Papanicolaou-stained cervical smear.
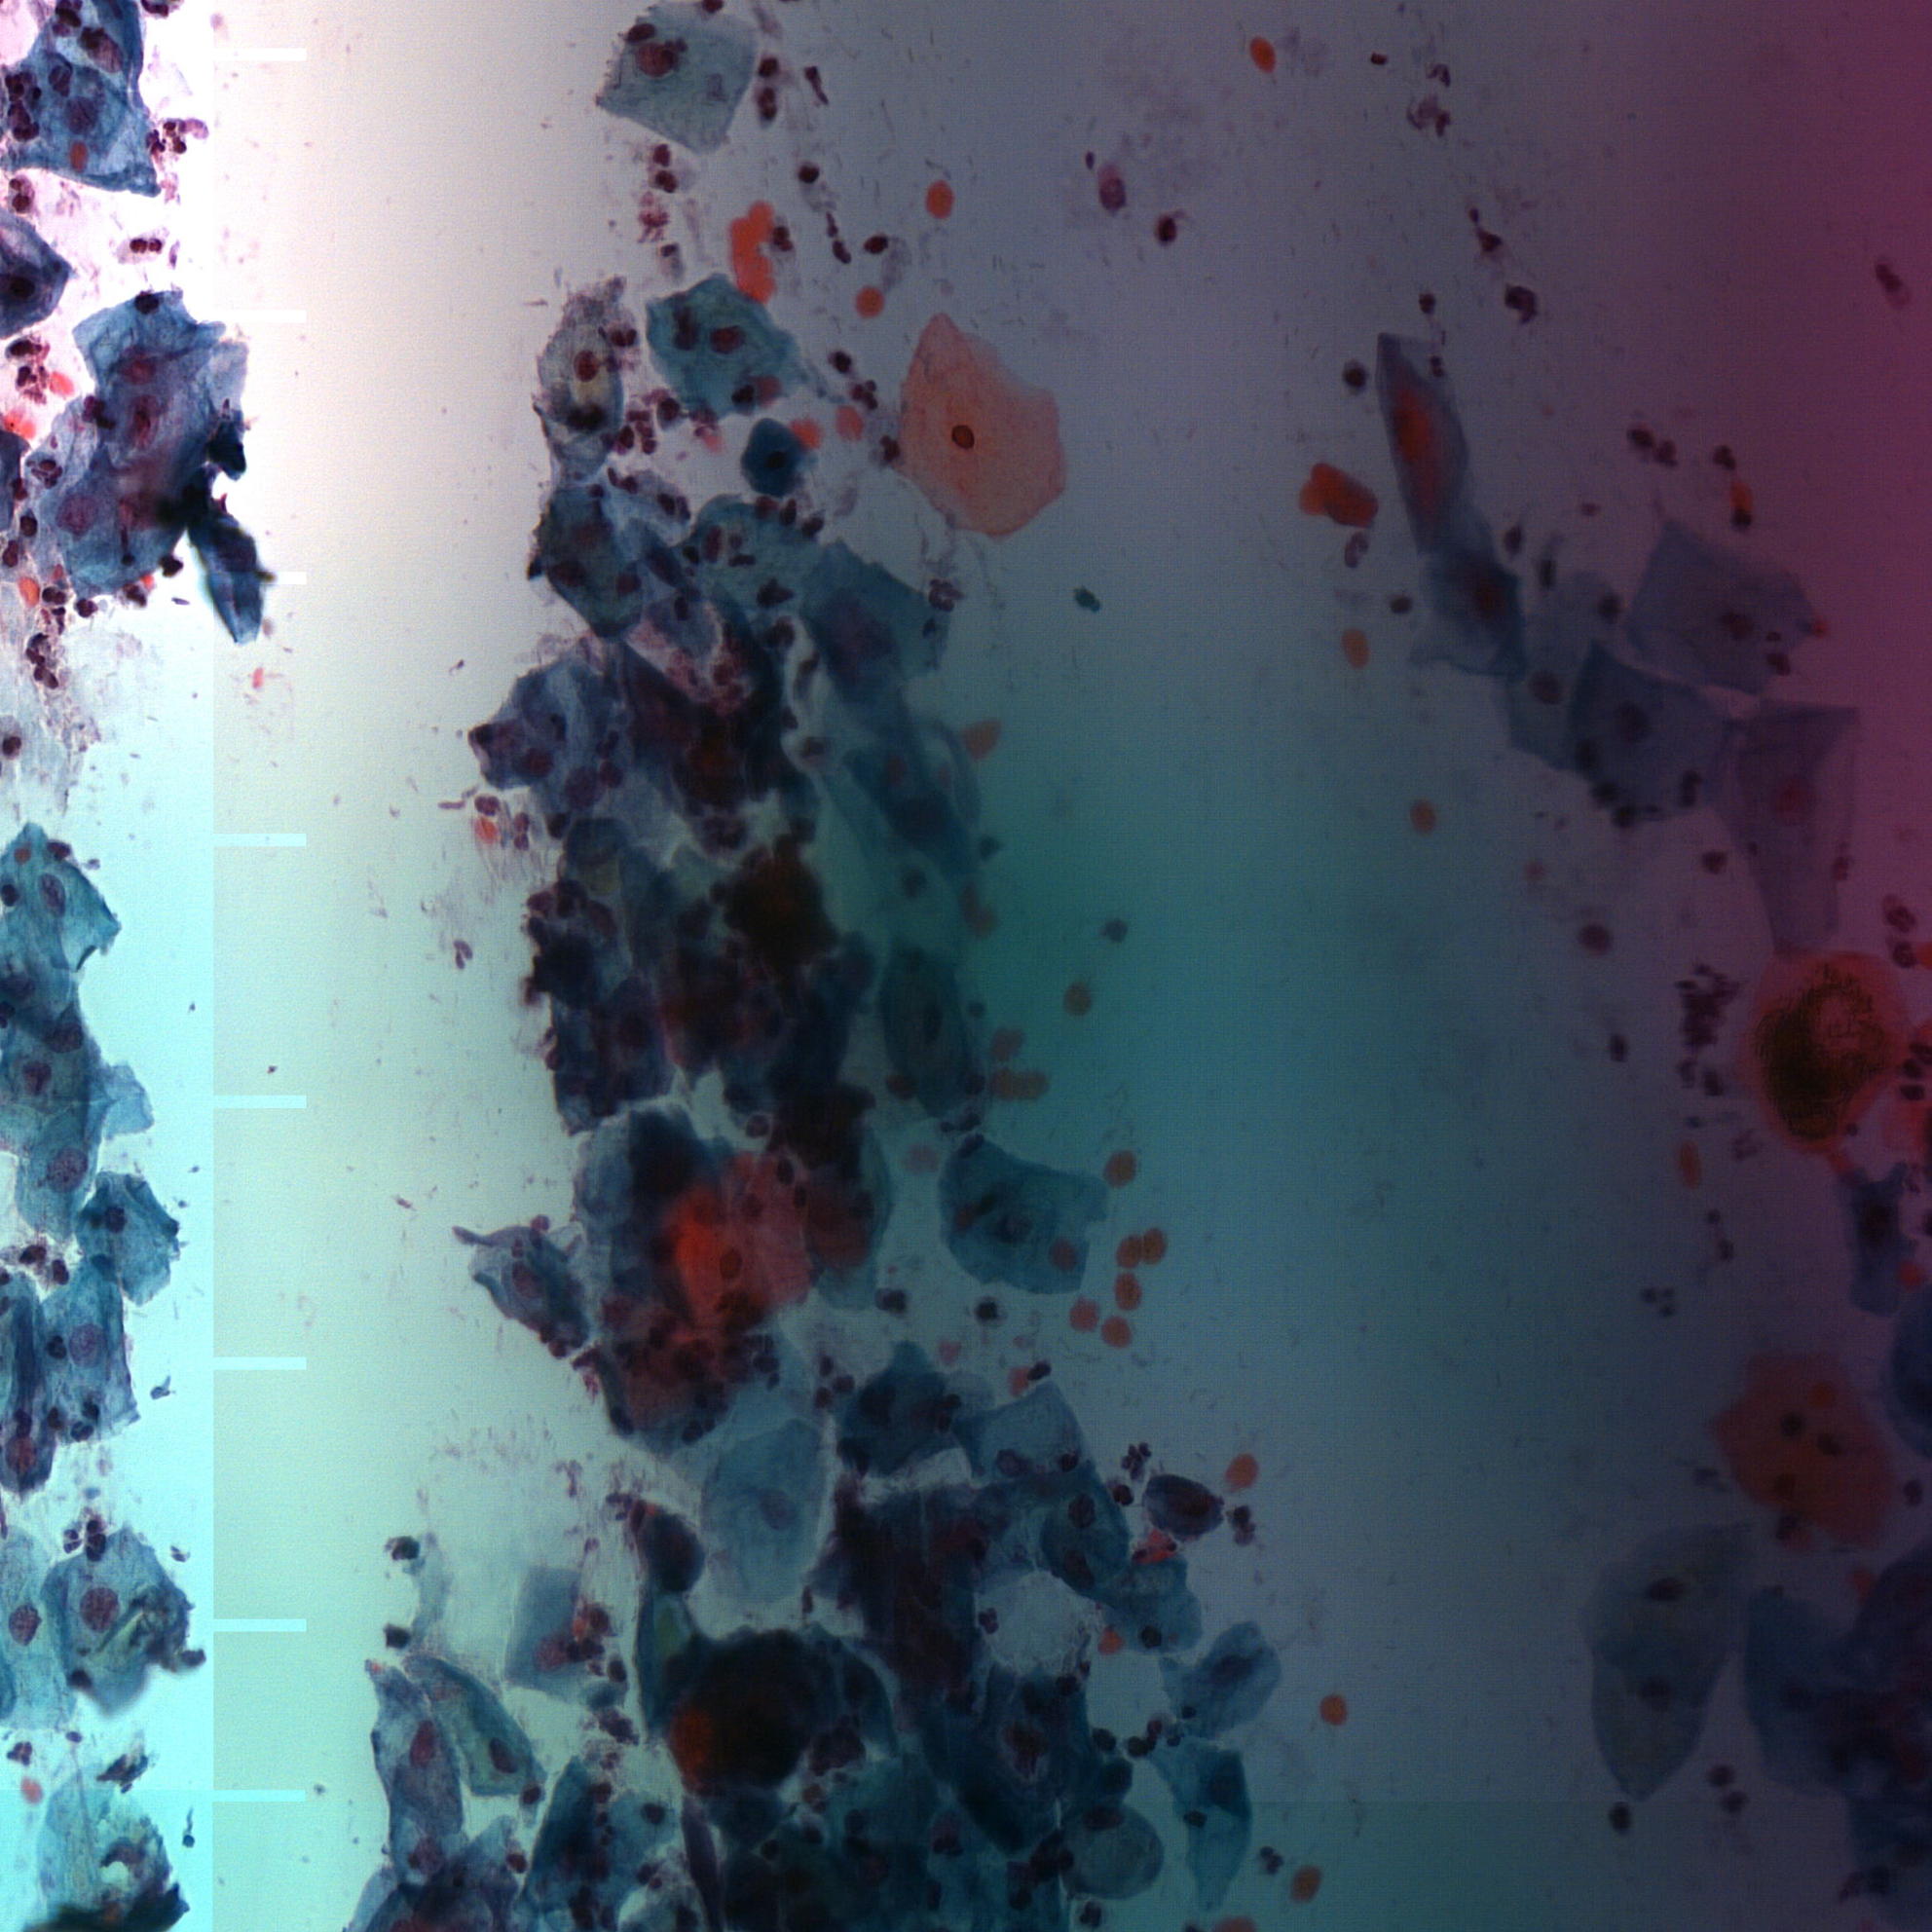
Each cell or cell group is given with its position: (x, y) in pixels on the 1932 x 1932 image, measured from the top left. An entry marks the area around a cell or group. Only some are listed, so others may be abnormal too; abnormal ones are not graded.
Abnormal cells (epithelial cell abnormality): (169, 443)
Normal cells (NILM): (87, 118); (49, 928); (42, 1119); (56, 1364); (104, 1617)